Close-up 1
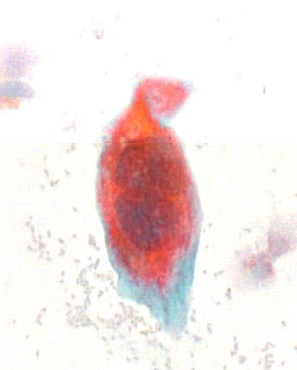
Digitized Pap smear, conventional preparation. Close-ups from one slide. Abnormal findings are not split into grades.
Read as abnormal epithelial cells.
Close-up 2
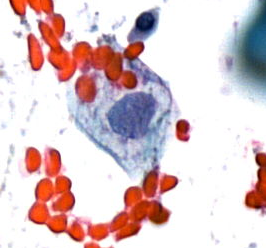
Interpretation: abnormal epithelial cells.
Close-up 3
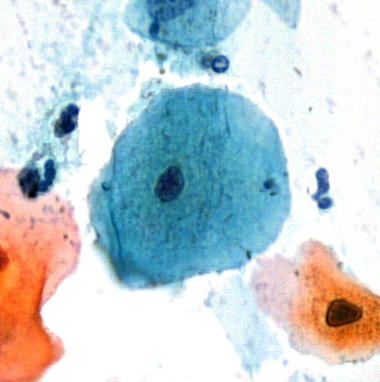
Interpretation: normal, NILM.